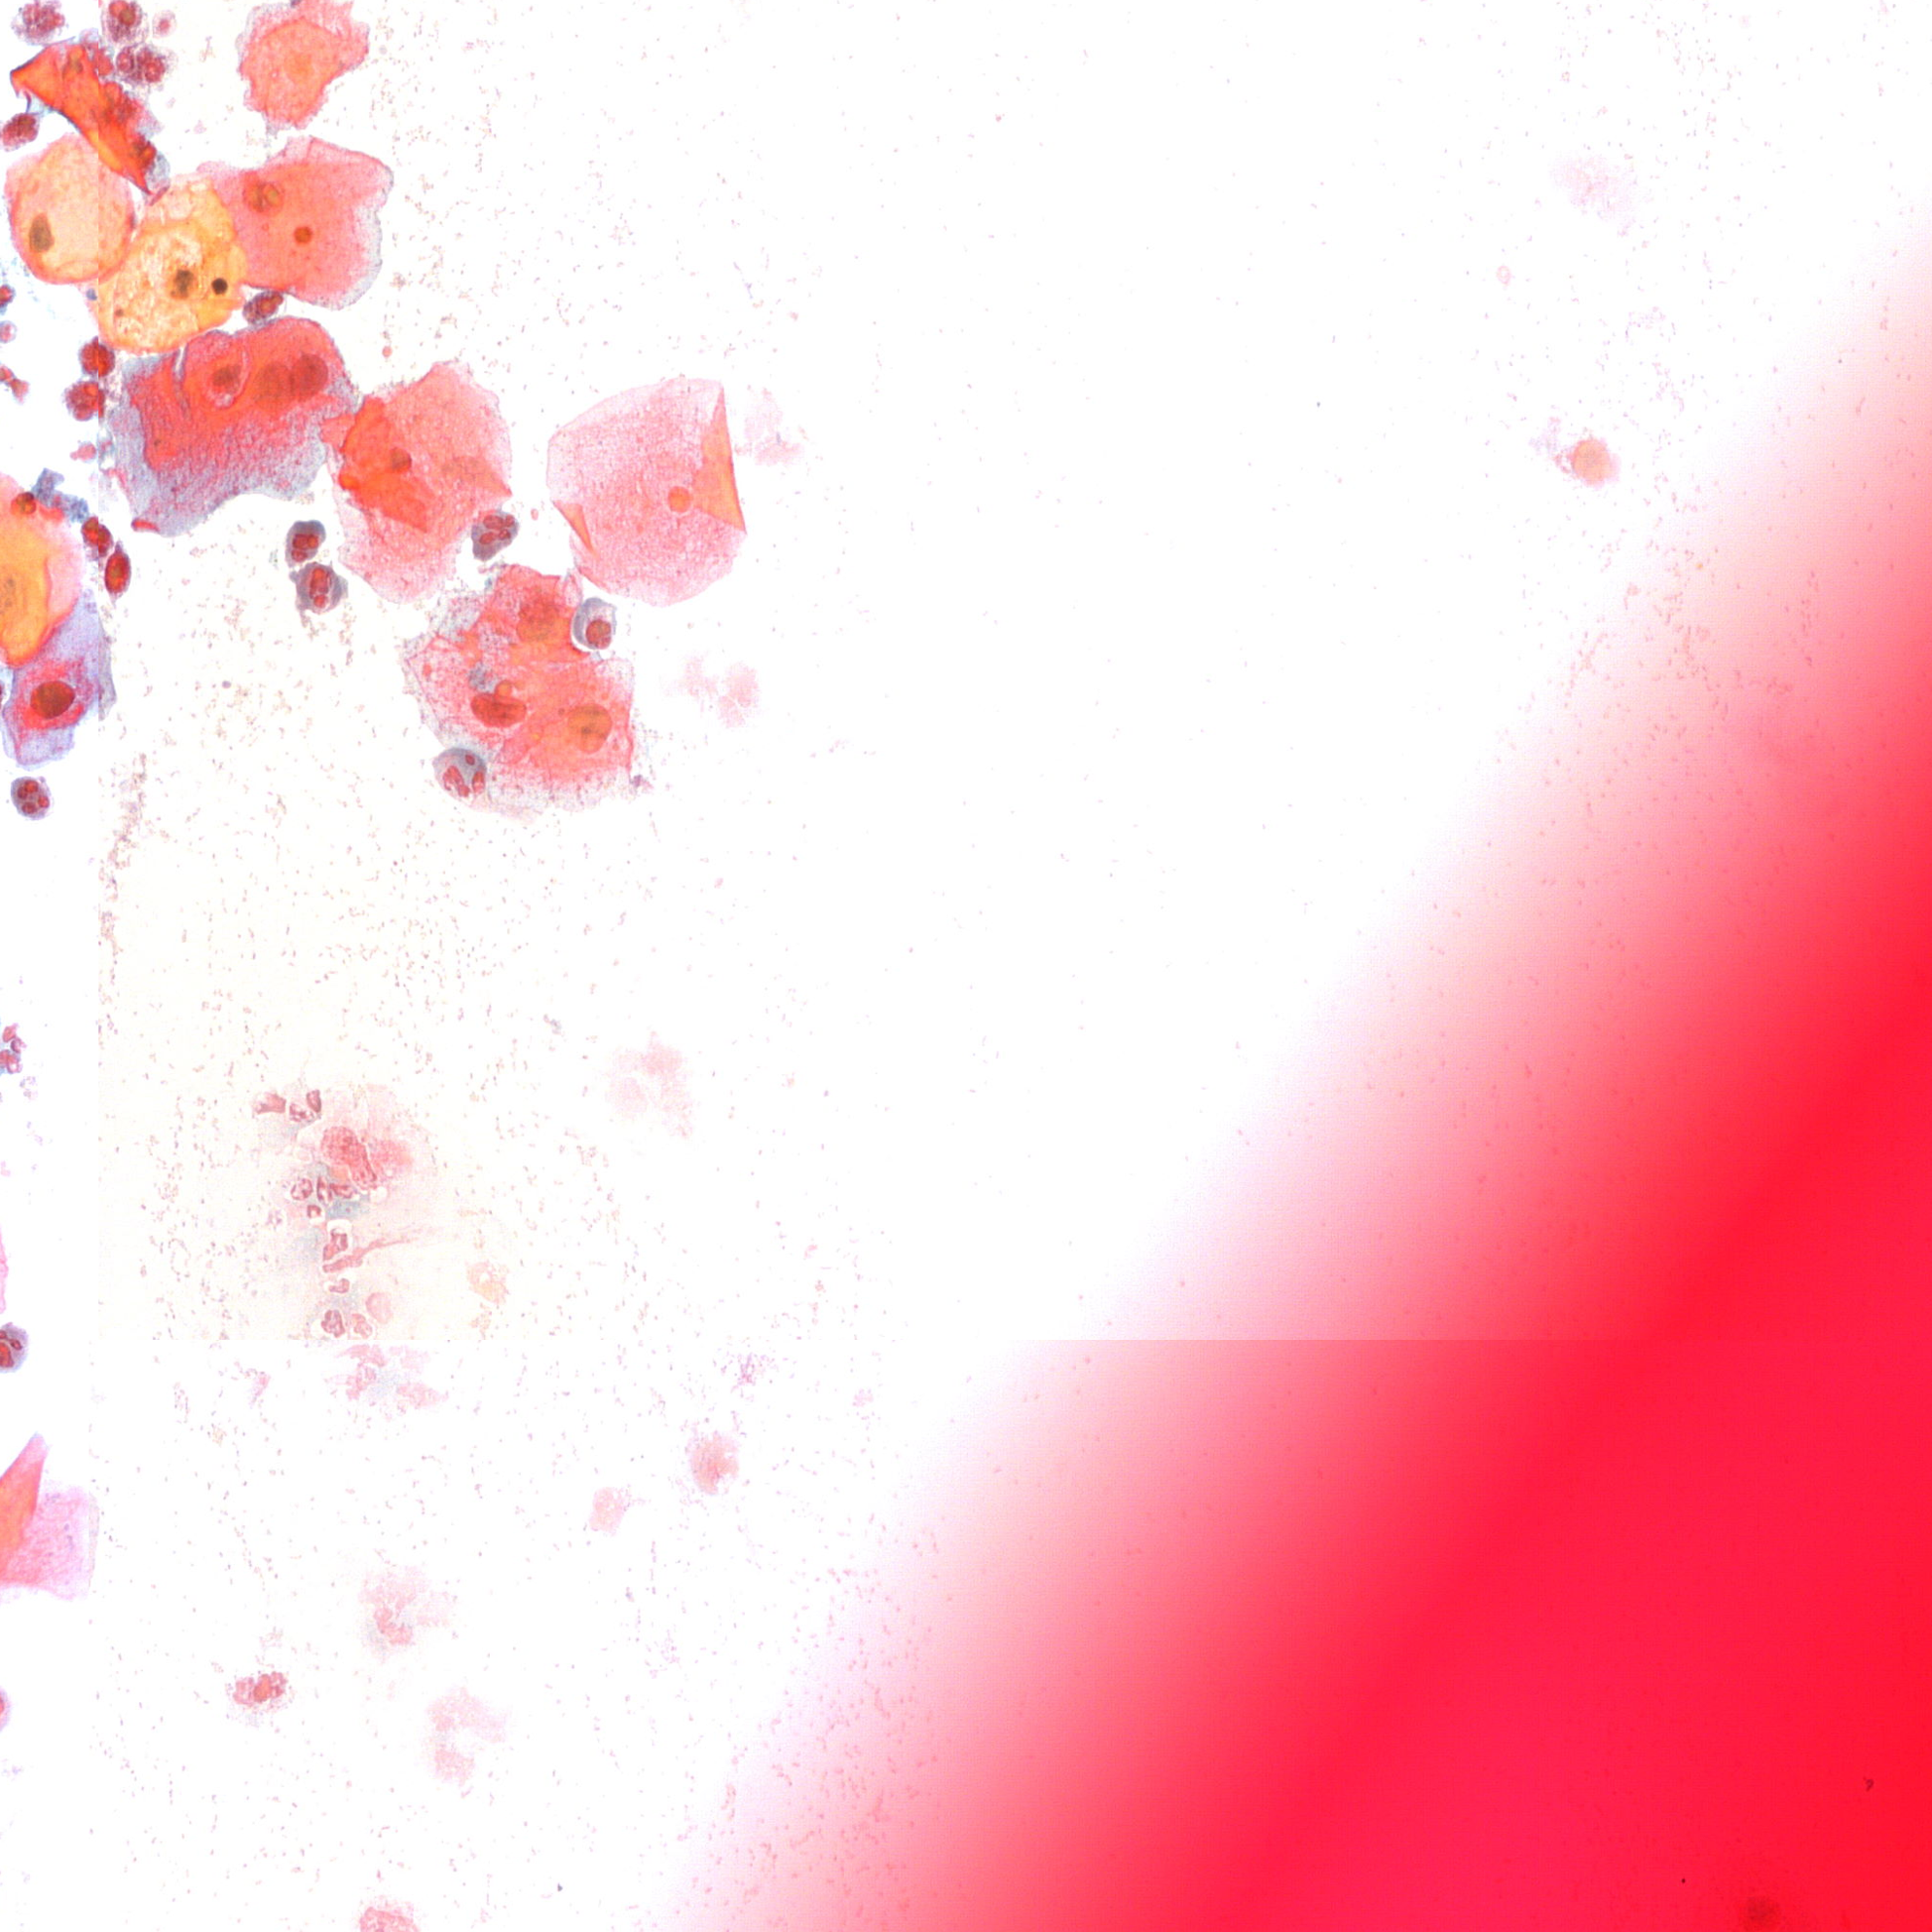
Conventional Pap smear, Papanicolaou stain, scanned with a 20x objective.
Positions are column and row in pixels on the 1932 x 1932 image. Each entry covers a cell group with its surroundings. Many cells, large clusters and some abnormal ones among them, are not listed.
Epithelial cell abnormality: column 49, row 620
No epithelial abnormality (NILM): column 94, row 235; column 653, row 490; column 534, row 703